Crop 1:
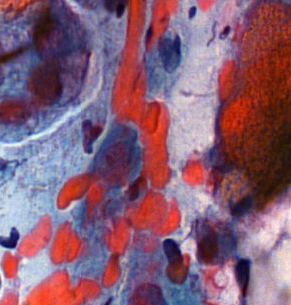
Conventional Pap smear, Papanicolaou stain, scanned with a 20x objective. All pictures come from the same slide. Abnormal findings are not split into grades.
Interpretation: no epithelial abnormality (NILM).
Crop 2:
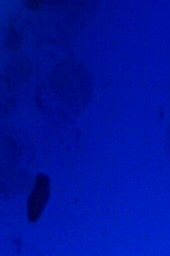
Classified as not suitable for evaluation.
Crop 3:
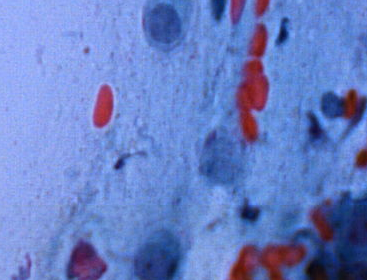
Not suitable for evaluation.
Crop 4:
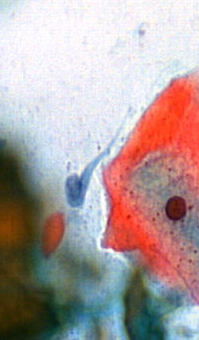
Seen here: not suitable for evaluation.
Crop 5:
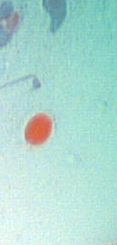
Not suitable for evaluation.
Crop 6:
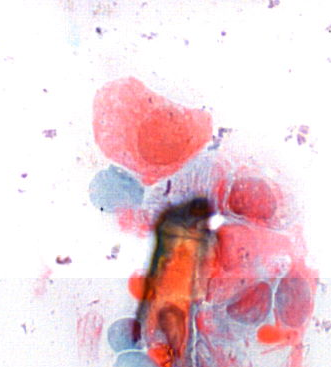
Abnormal epithelial cells.